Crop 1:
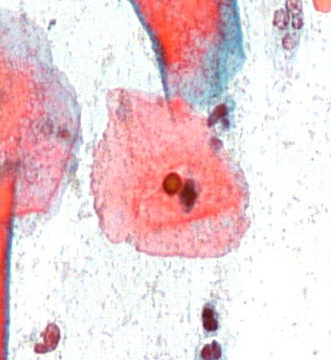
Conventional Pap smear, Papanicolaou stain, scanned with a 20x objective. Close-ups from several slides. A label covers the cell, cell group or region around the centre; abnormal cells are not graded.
Screening result: no epithelial abnormality (NILM)
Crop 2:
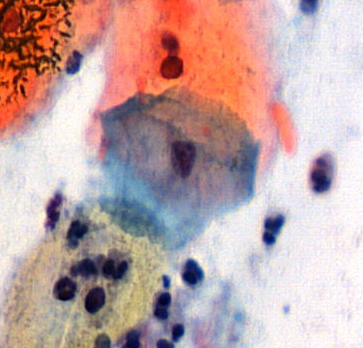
Screening result: not interpretable
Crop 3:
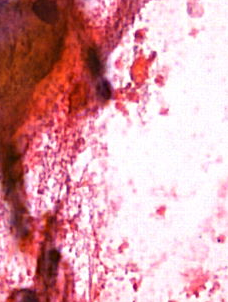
Screening result: not interpretable
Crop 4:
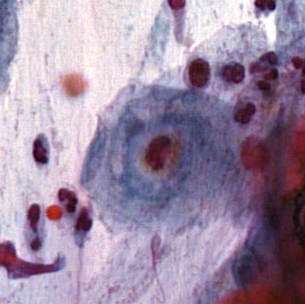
Screening result: not interpretable